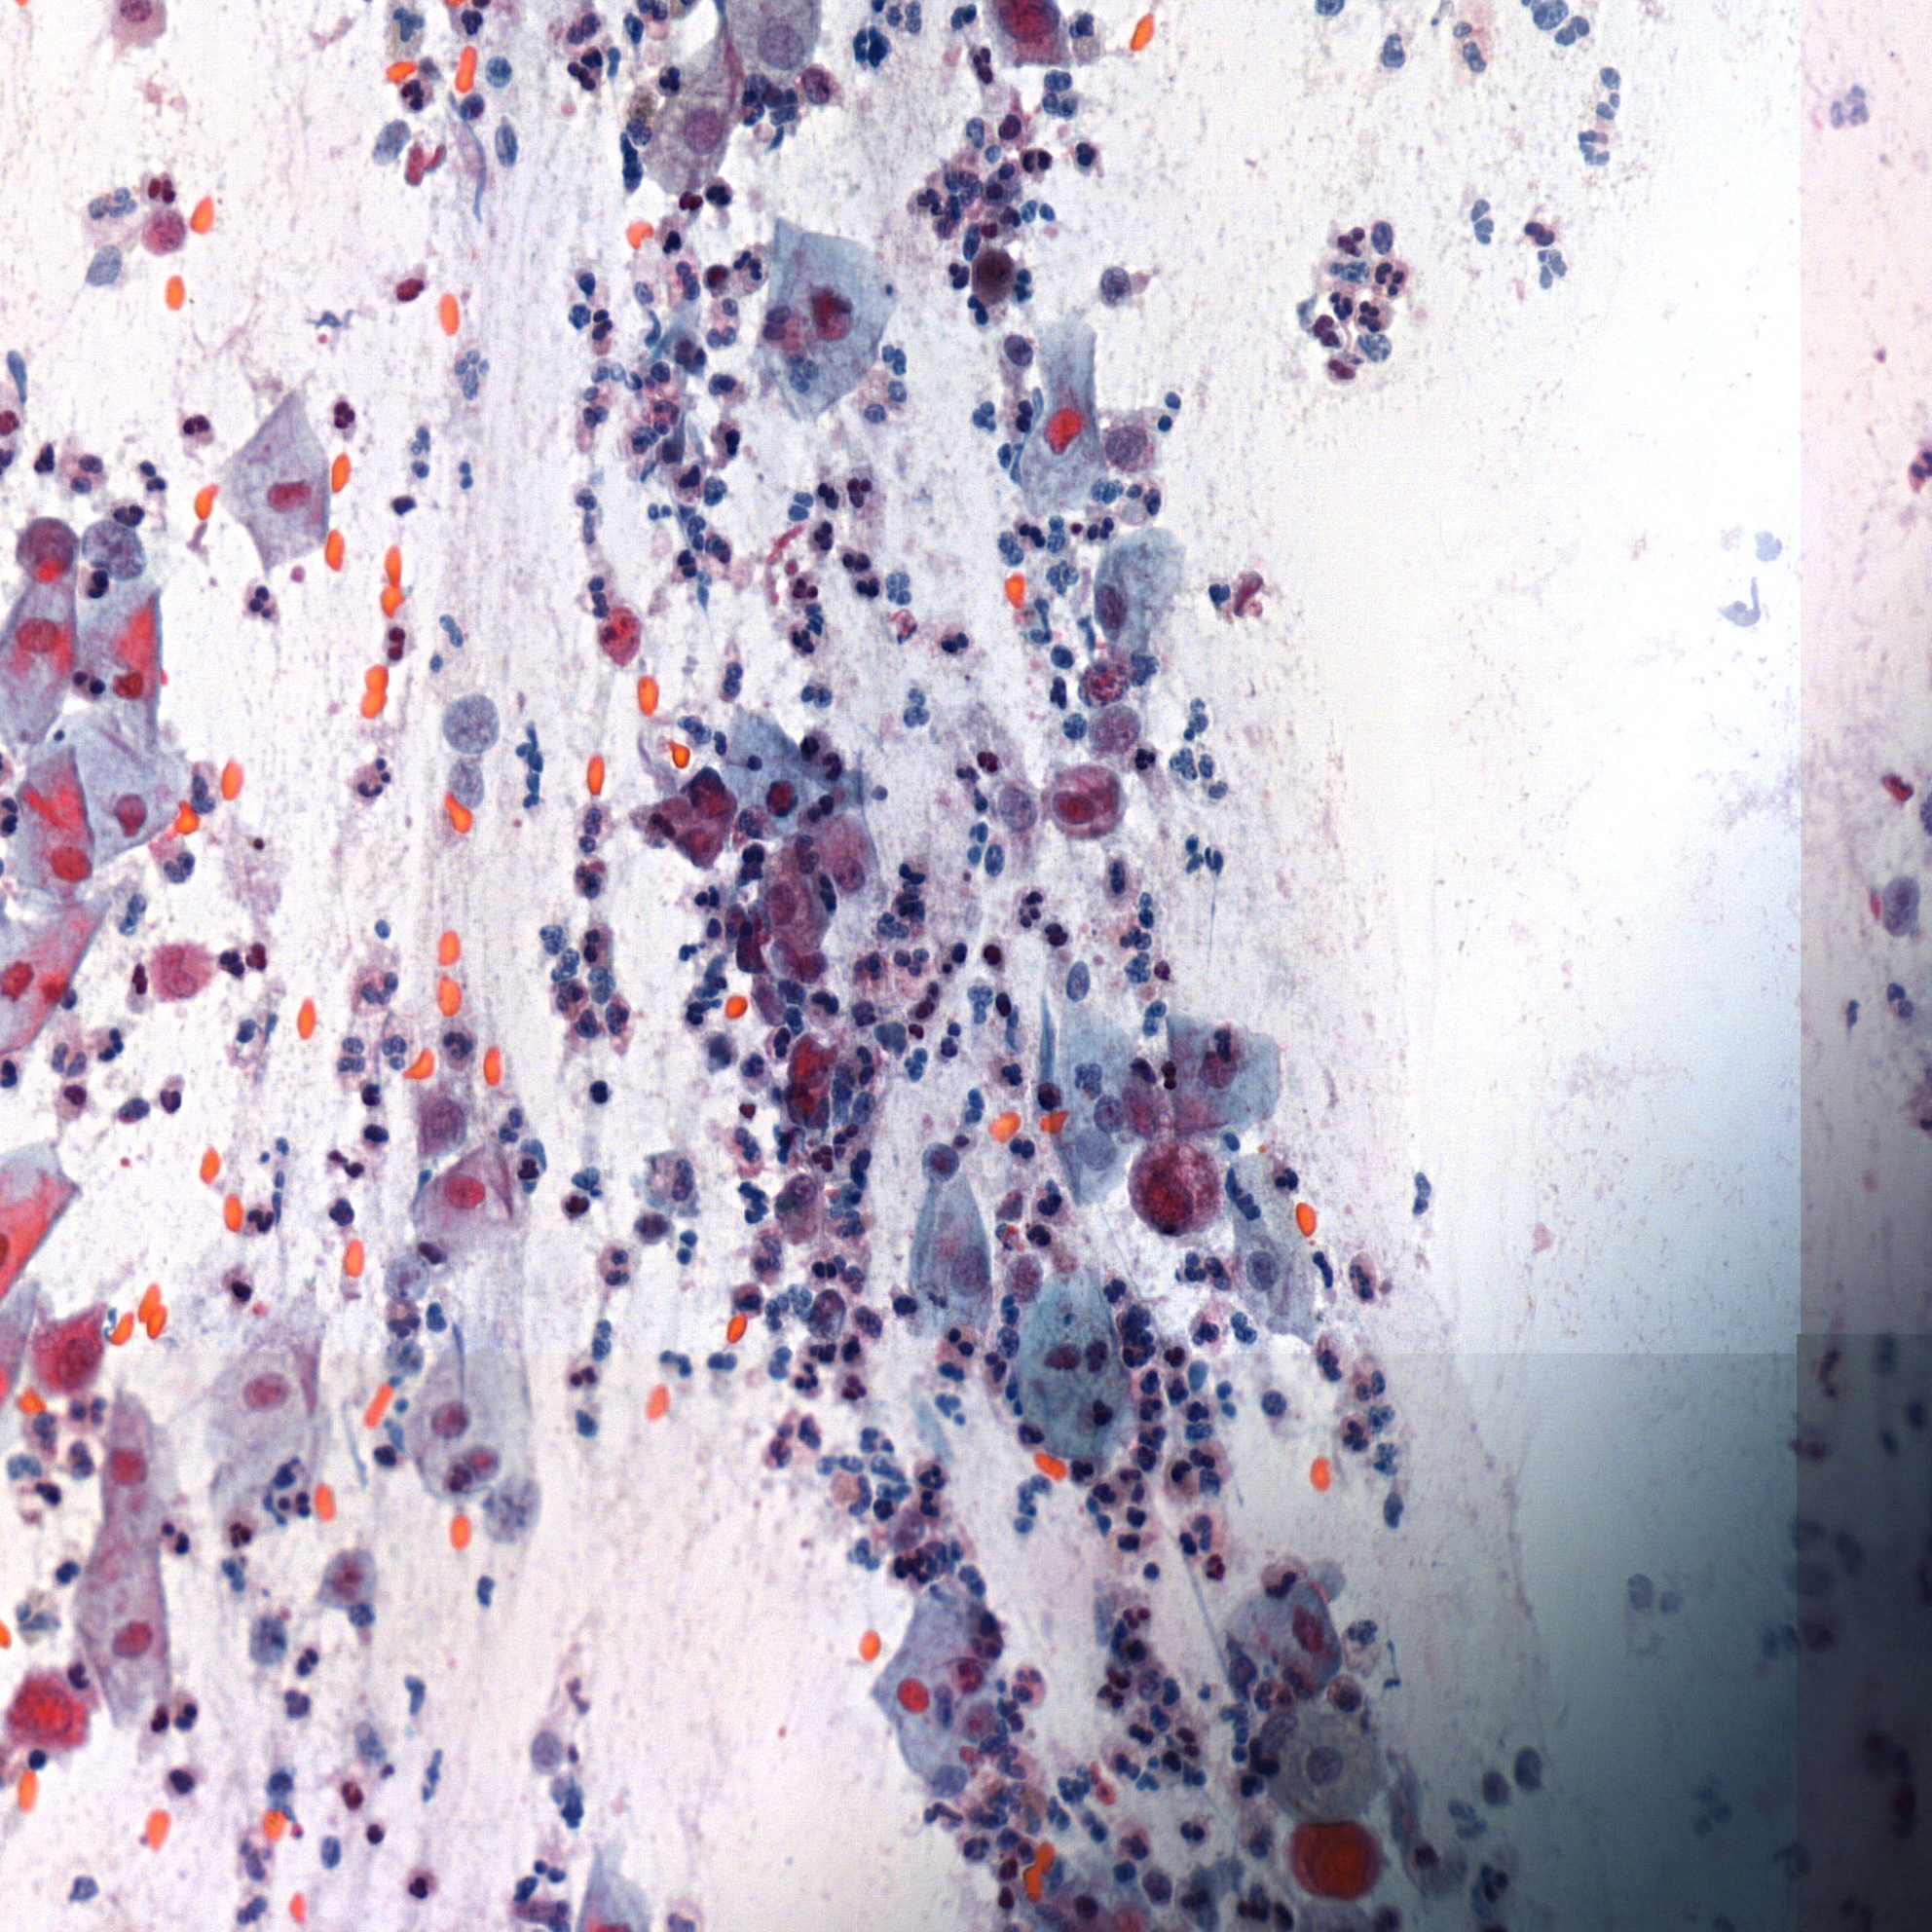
Conventional Pap smear, Papanicolaou stain, scanned with a 20x objective.
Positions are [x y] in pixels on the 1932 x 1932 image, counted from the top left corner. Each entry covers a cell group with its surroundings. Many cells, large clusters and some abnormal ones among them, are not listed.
Negative for intraepithelial lesion or malignancy (NILM): [820 316]; [1135 588]; [949 1237]; [1064 1371]